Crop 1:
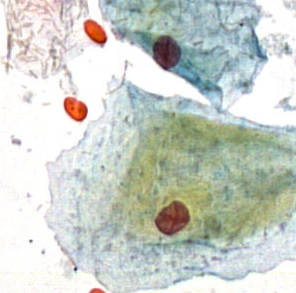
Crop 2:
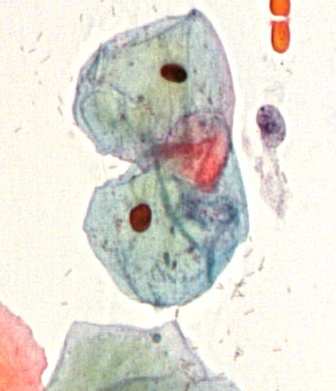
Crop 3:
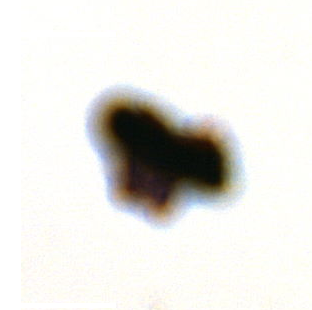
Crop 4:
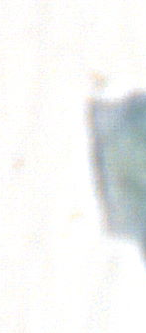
Conventional Pap smear, Papanicolaou stain, scanned with a 20x objective.
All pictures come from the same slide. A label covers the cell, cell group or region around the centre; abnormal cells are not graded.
Crop 1: negative for intraepithelial lesion or malignancy (NILM)
Crop 2: negative for intraepithelial lesion or malignancy (NILM)
Crop 3: not interpretable
Crop 4: not interpretable